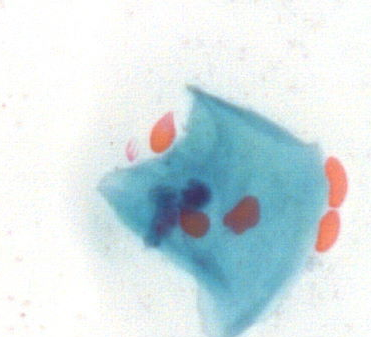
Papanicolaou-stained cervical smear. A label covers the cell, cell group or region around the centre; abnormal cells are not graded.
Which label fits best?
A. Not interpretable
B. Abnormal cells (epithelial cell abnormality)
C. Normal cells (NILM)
C. Normal cells (NILM)